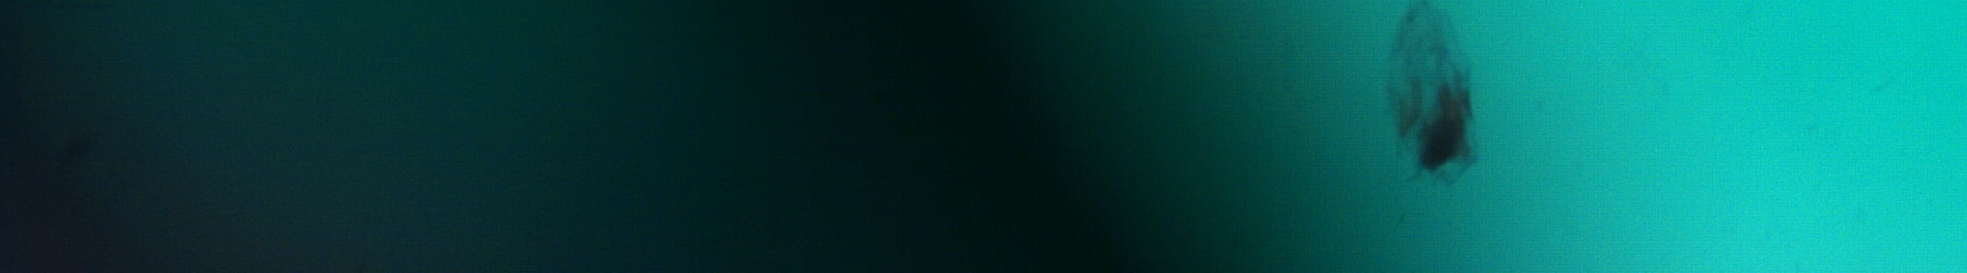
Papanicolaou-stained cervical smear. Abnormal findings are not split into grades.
Seen here: not suitable for evaluation.